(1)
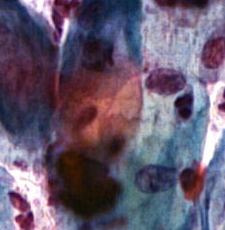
Cervical cytology (conventional smear), Papanicolaou stain.
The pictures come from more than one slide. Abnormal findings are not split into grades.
Screening result: abnormal cells (epithelial cell abnormality)
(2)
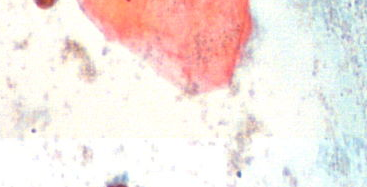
Screening result: not suitable for evaluation
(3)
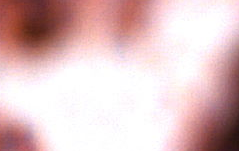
Screening result: not suitable for evaluation